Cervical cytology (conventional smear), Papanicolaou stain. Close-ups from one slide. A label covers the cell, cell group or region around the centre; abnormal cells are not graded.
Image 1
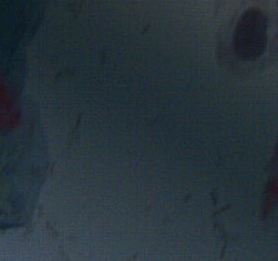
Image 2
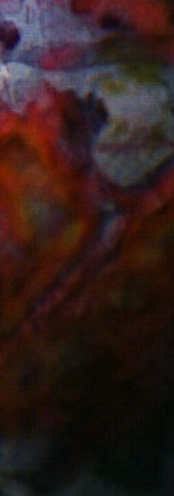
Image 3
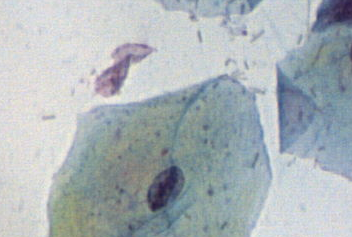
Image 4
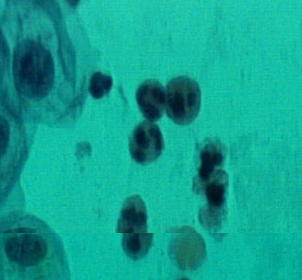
Image 1: not suitable for evaluation
Image 2: not suitable for evaluation
Image 3: not suitable for evaluation
Image 4: abnormal cells (epithelial cell abnormality)